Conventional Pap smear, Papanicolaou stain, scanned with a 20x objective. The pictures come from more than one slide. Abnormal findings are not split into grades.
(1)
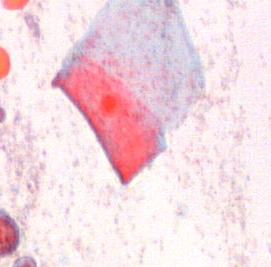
{"screening_result": "not interpretable"}
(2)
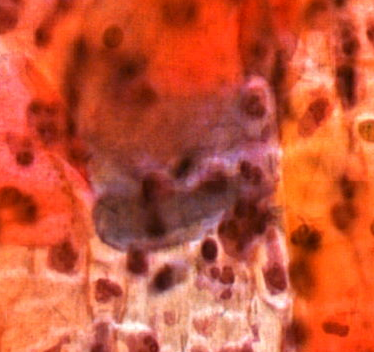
{"screening_result": "not interpretable"}
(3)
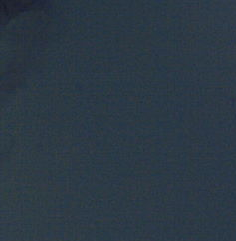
{"screening_result": "not interpretable"}
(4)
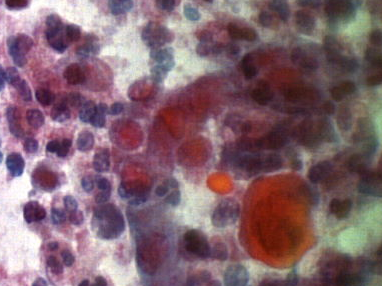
{"screening_result": "abnormal cells (epithelial cell abnormality)"}
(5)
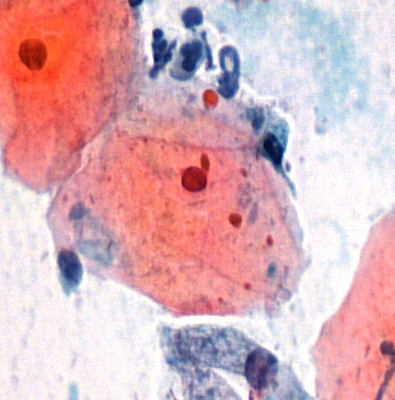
{"screening_result": "normal cells (NILM)"}